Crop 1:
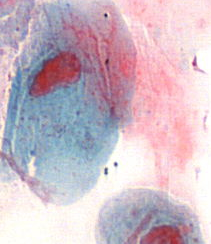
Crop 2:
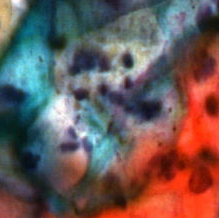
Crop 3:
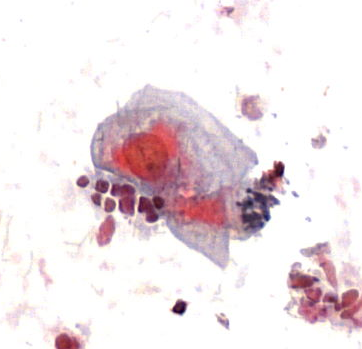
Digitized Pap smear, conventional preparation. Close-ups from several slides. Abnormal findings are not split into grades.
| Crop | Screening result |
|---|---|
| 1 | epithelial cell abnormality |
| 2 | not interpretable |
| 3 | normal, NILM |